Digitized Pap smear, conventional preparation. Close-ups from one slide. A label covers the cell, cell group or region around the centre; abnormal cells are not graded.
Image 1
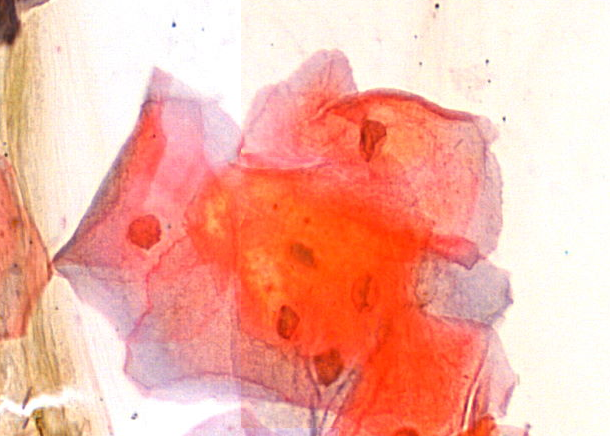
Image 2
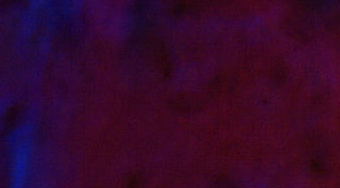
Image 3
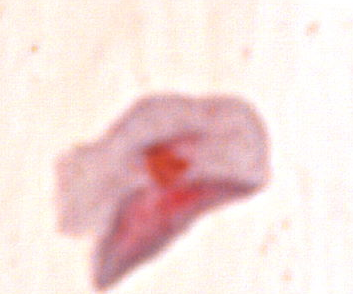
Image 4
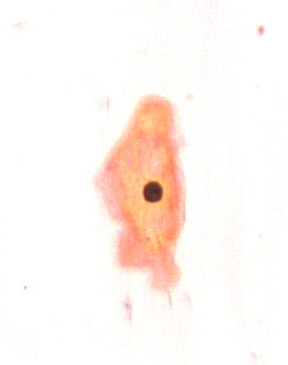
Image 1: normal, NILM
Image 2: not interpretable
Image 3: not interpretable
Image 4: not interpretable